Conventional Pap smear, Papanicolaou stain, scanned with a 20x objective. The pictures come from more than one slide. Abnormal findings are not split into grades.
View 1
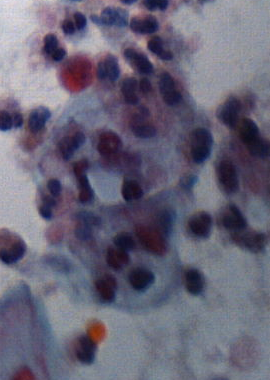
{"screening_result": "not interpretable"}
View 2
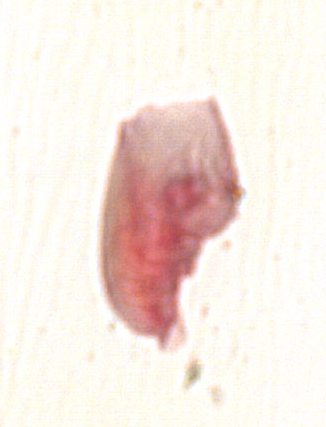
{"screening_result": "not interpretable"}
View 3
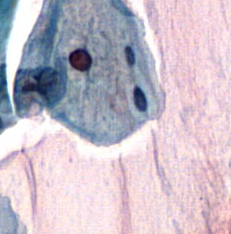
{"screening_result": "normal cells (NILM)"}
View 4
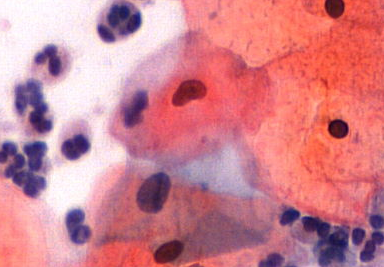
{"screening_result": "normal cells (NILM)"}
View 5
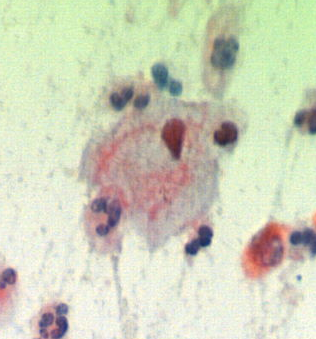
{"screening_result": "not interpretable"}
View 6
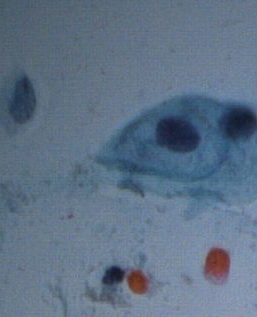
{"screening_result": "abnormal cells (epithelial cell abnormality)"}
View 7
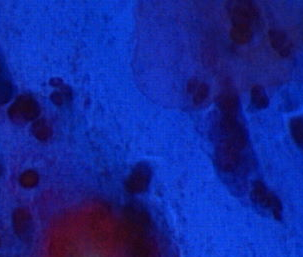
{"screening_result": "not interpretable"}
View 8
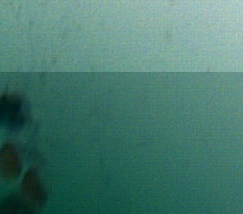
{"screening_result": "not interpretable"}